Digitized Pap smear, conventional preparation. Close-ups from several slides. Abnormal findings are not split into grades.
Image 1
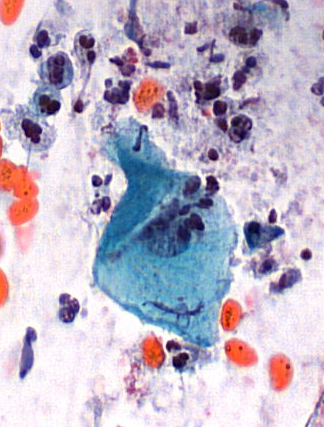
Screening result: abnormal cells (epithelial cell abnormality)
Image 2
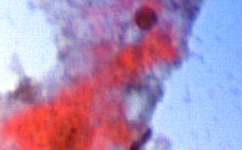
Screening result: not suitable for evaluation
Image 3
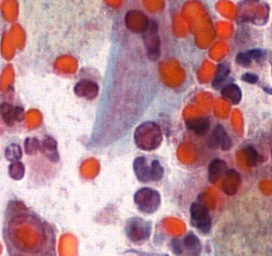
Screening result: not suitable for evaluation
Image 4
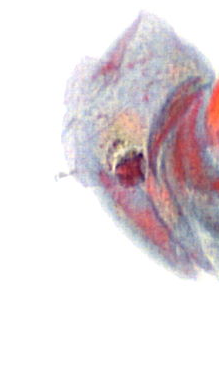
Screening result: normal, NILM
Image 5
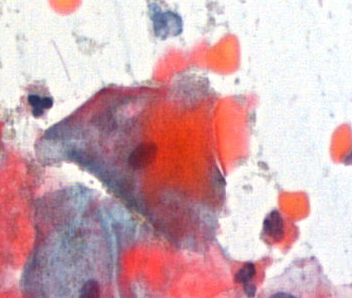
Screening result: normal, NILM
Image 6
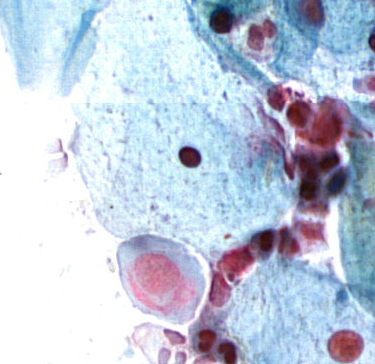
Screening result: abnormal cells (epithelial cell abnormality)
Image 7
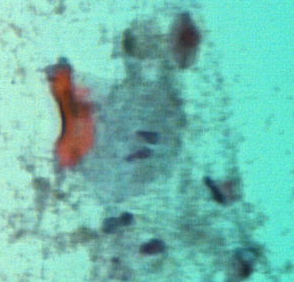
Screening result: not suitable for evaluation
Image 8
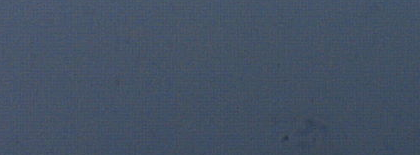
Screening result: not suitable for evaluation